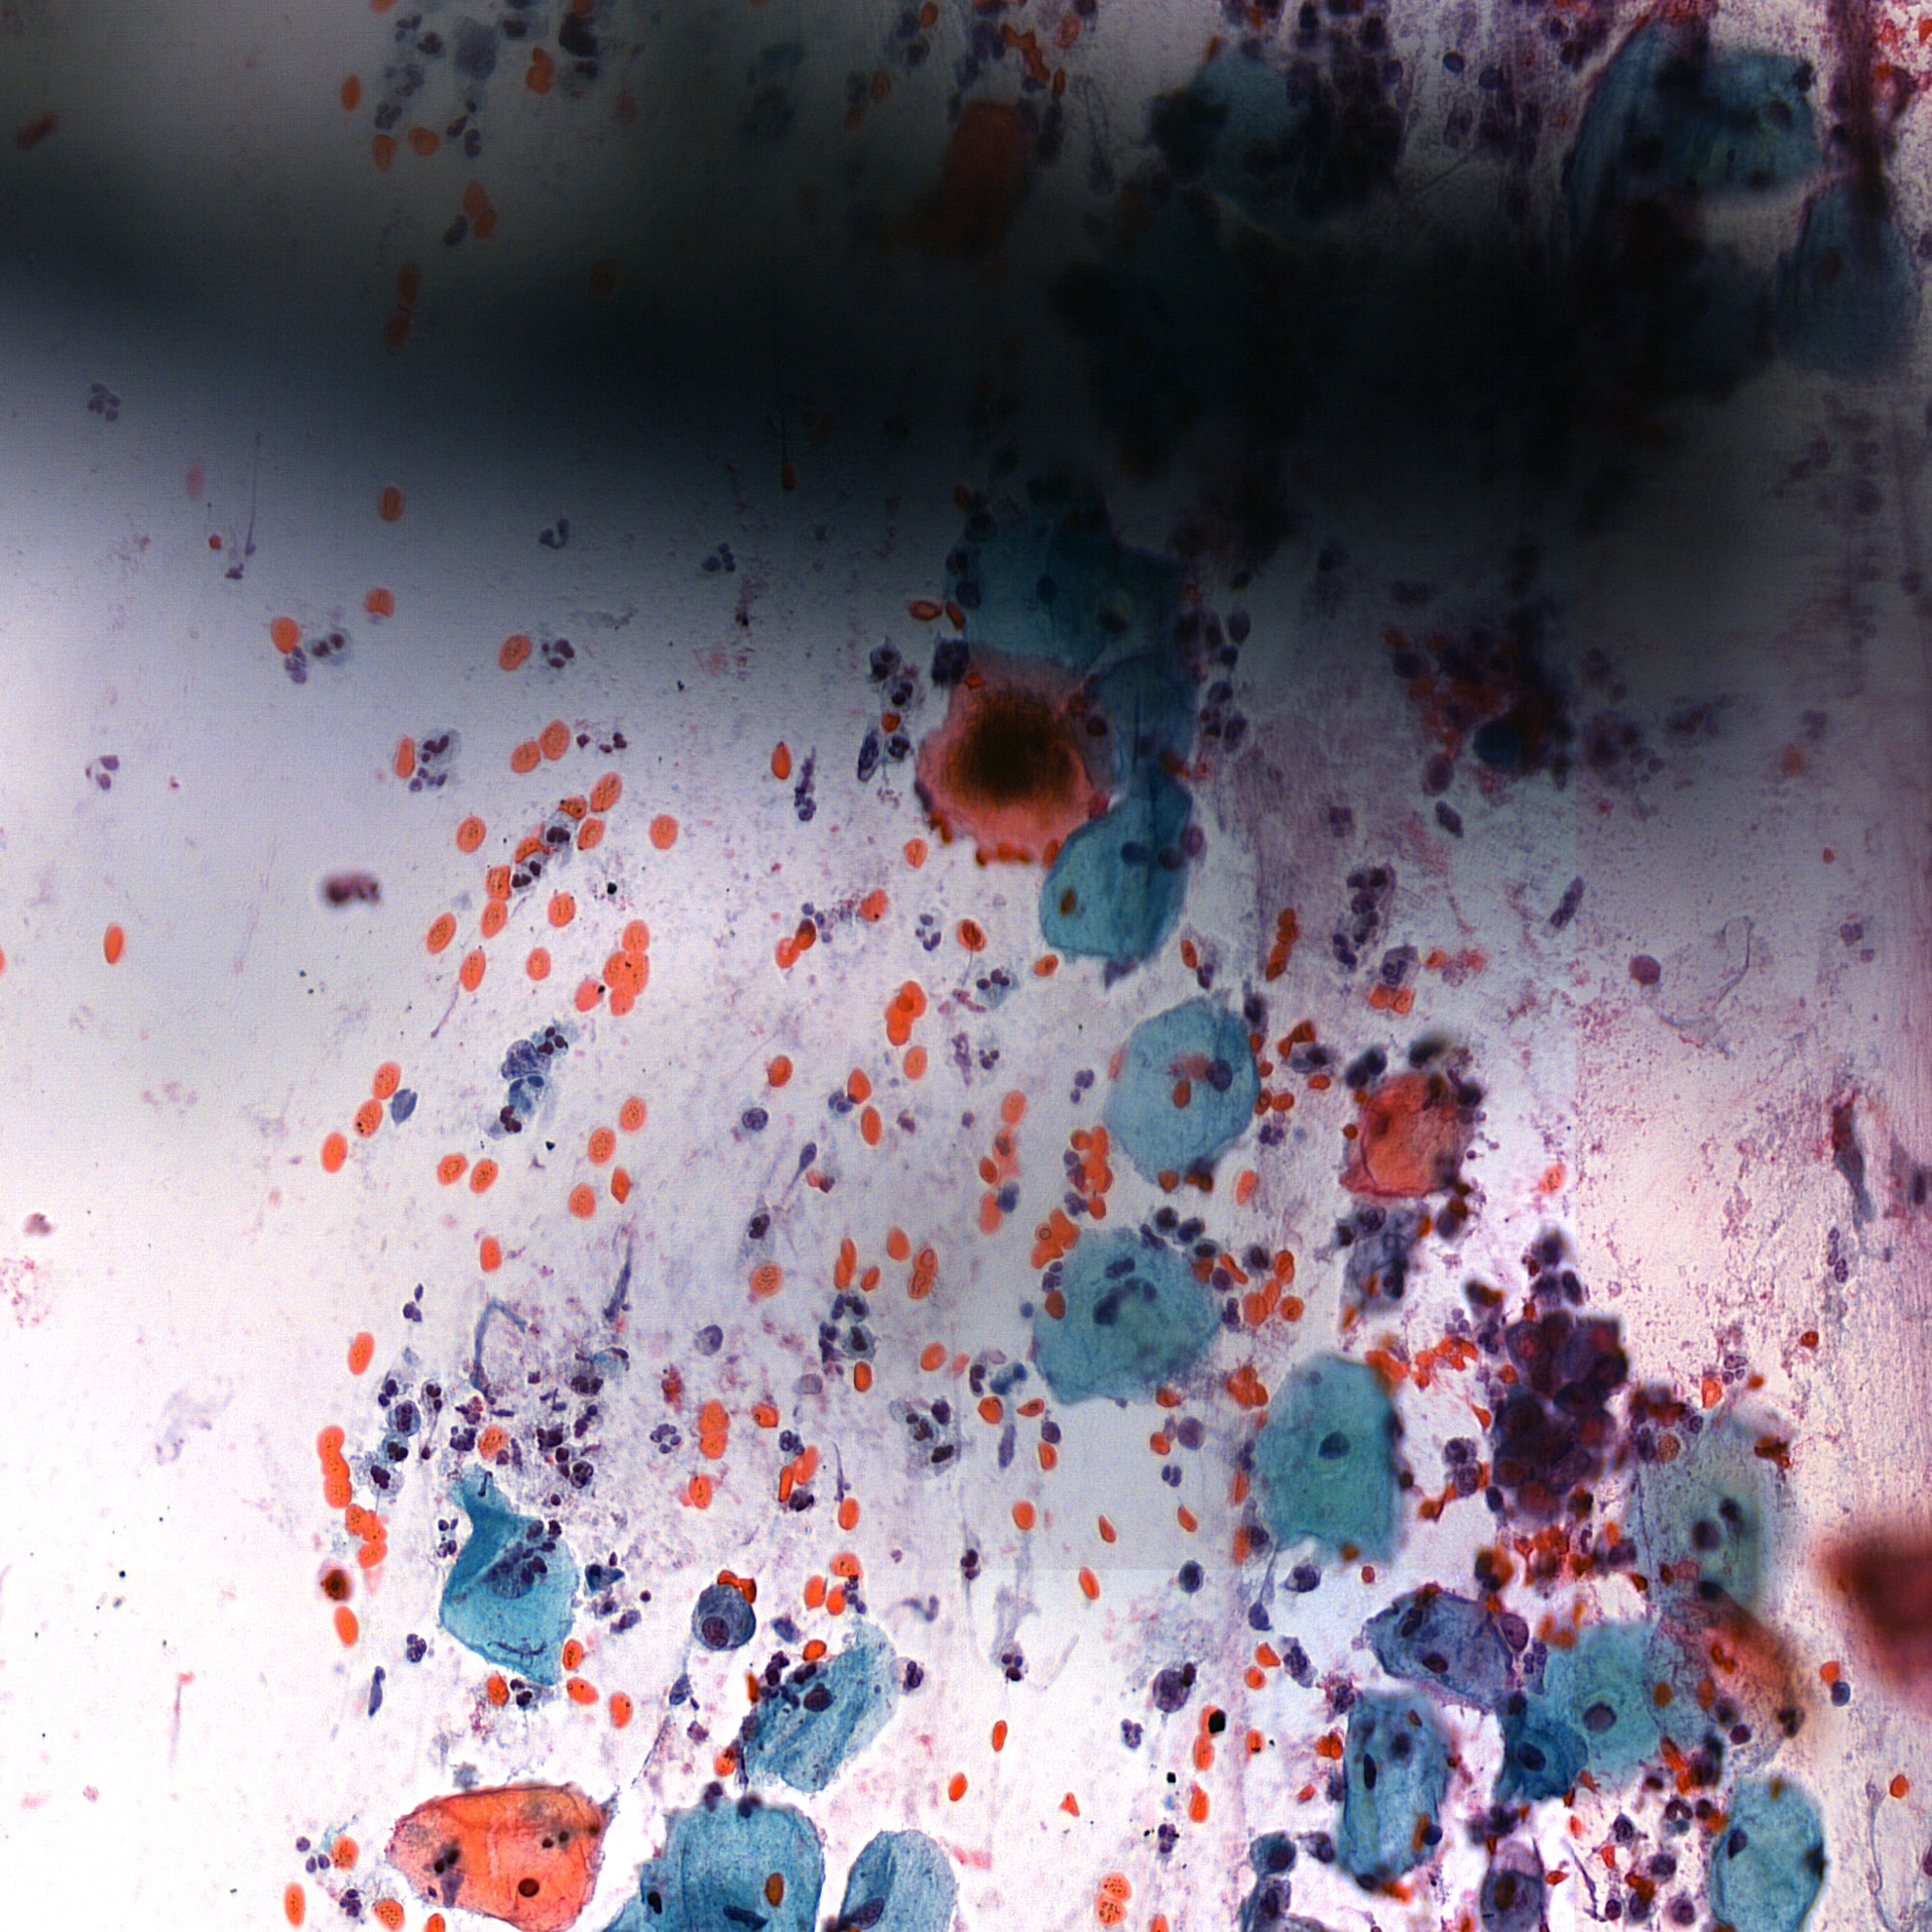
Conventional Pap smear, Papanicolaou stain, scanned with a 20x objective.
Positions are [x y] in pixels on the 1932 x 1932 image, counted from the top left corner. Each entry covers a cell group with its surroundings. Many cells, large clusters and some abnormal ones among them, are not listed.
Abnormal cells (epithelial cell abnormality): [506 1556]
Normal cells (NILM): [1186 1090]; [1398 1192]; [1117 1317]; [1323 1466]; [829 1706]; [1391 1765]; [502 1855]; [1763 1867]; [723 1874]
Not interpretable: [820 608]; [1883 1580]